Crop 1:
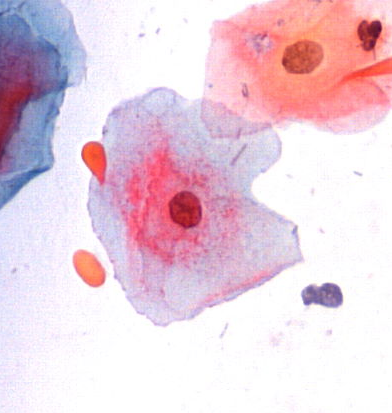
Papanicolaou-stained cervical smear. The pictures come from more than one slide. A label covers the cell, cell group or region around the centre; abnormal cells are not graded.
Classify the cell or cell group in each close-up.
Interpretation: no epithelial abnormality (NILM).
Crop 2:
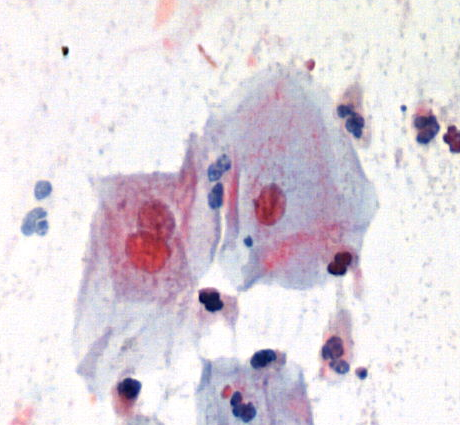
Seen here: epithelial cell abnormality.
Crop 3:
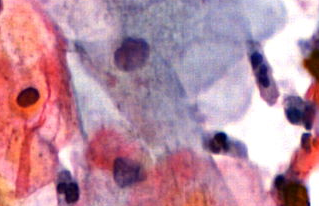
Interpretation: no epithelial abnormality (NILM).
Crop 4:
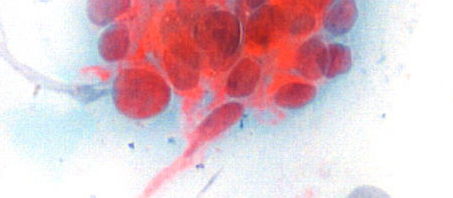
Epithelial cell abnormality.
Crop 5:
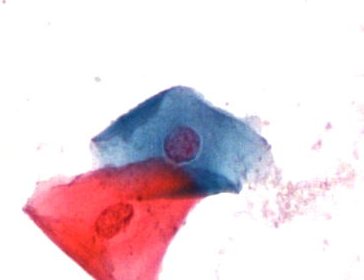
Read as no epithelial abnormality (NILM).
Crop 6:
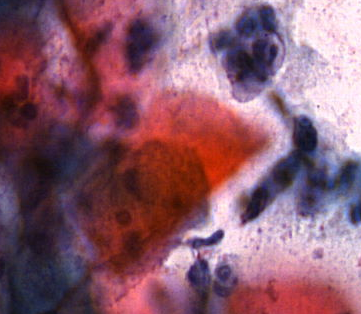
Classified as not interpretable.